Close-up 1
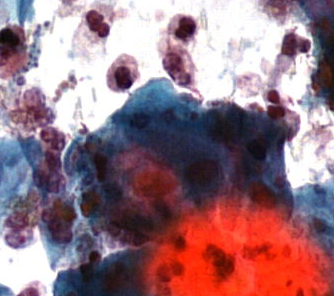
Cervical cytology (conventional smear), Papanicolaou stain.
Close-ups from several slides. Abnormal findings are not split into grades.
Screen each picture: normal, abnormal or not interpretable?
Interpretation: no epithelial abnormality (NILM).
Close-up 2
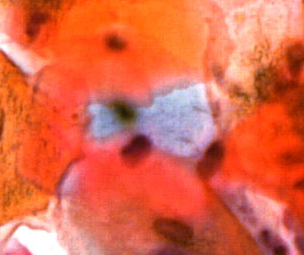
Seen here: unsuitable for assessment.
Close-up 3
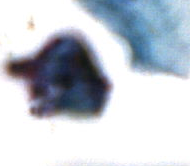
Unsuitable for assessment.
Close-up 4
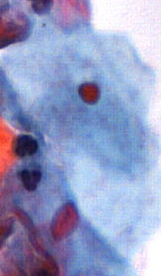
Interpretation: no epithelial abnormality (NILM).
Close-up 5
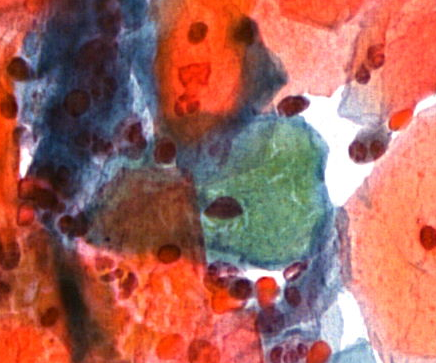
Interpretation: no epithelial abnormality (NILM).
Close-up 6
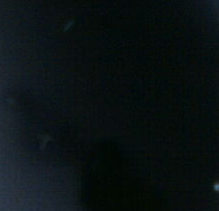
Seen here: unsuitable for assessment.
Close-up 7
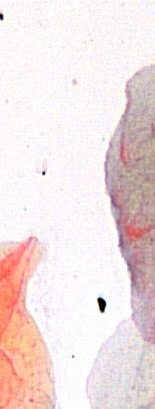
Seen here: unsuitable for assessment.
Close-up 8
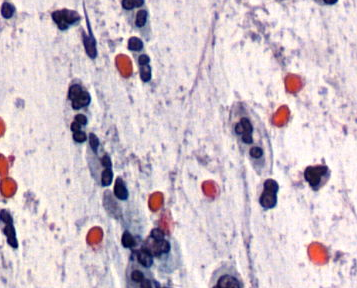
Classified as unsuitable for assessment.